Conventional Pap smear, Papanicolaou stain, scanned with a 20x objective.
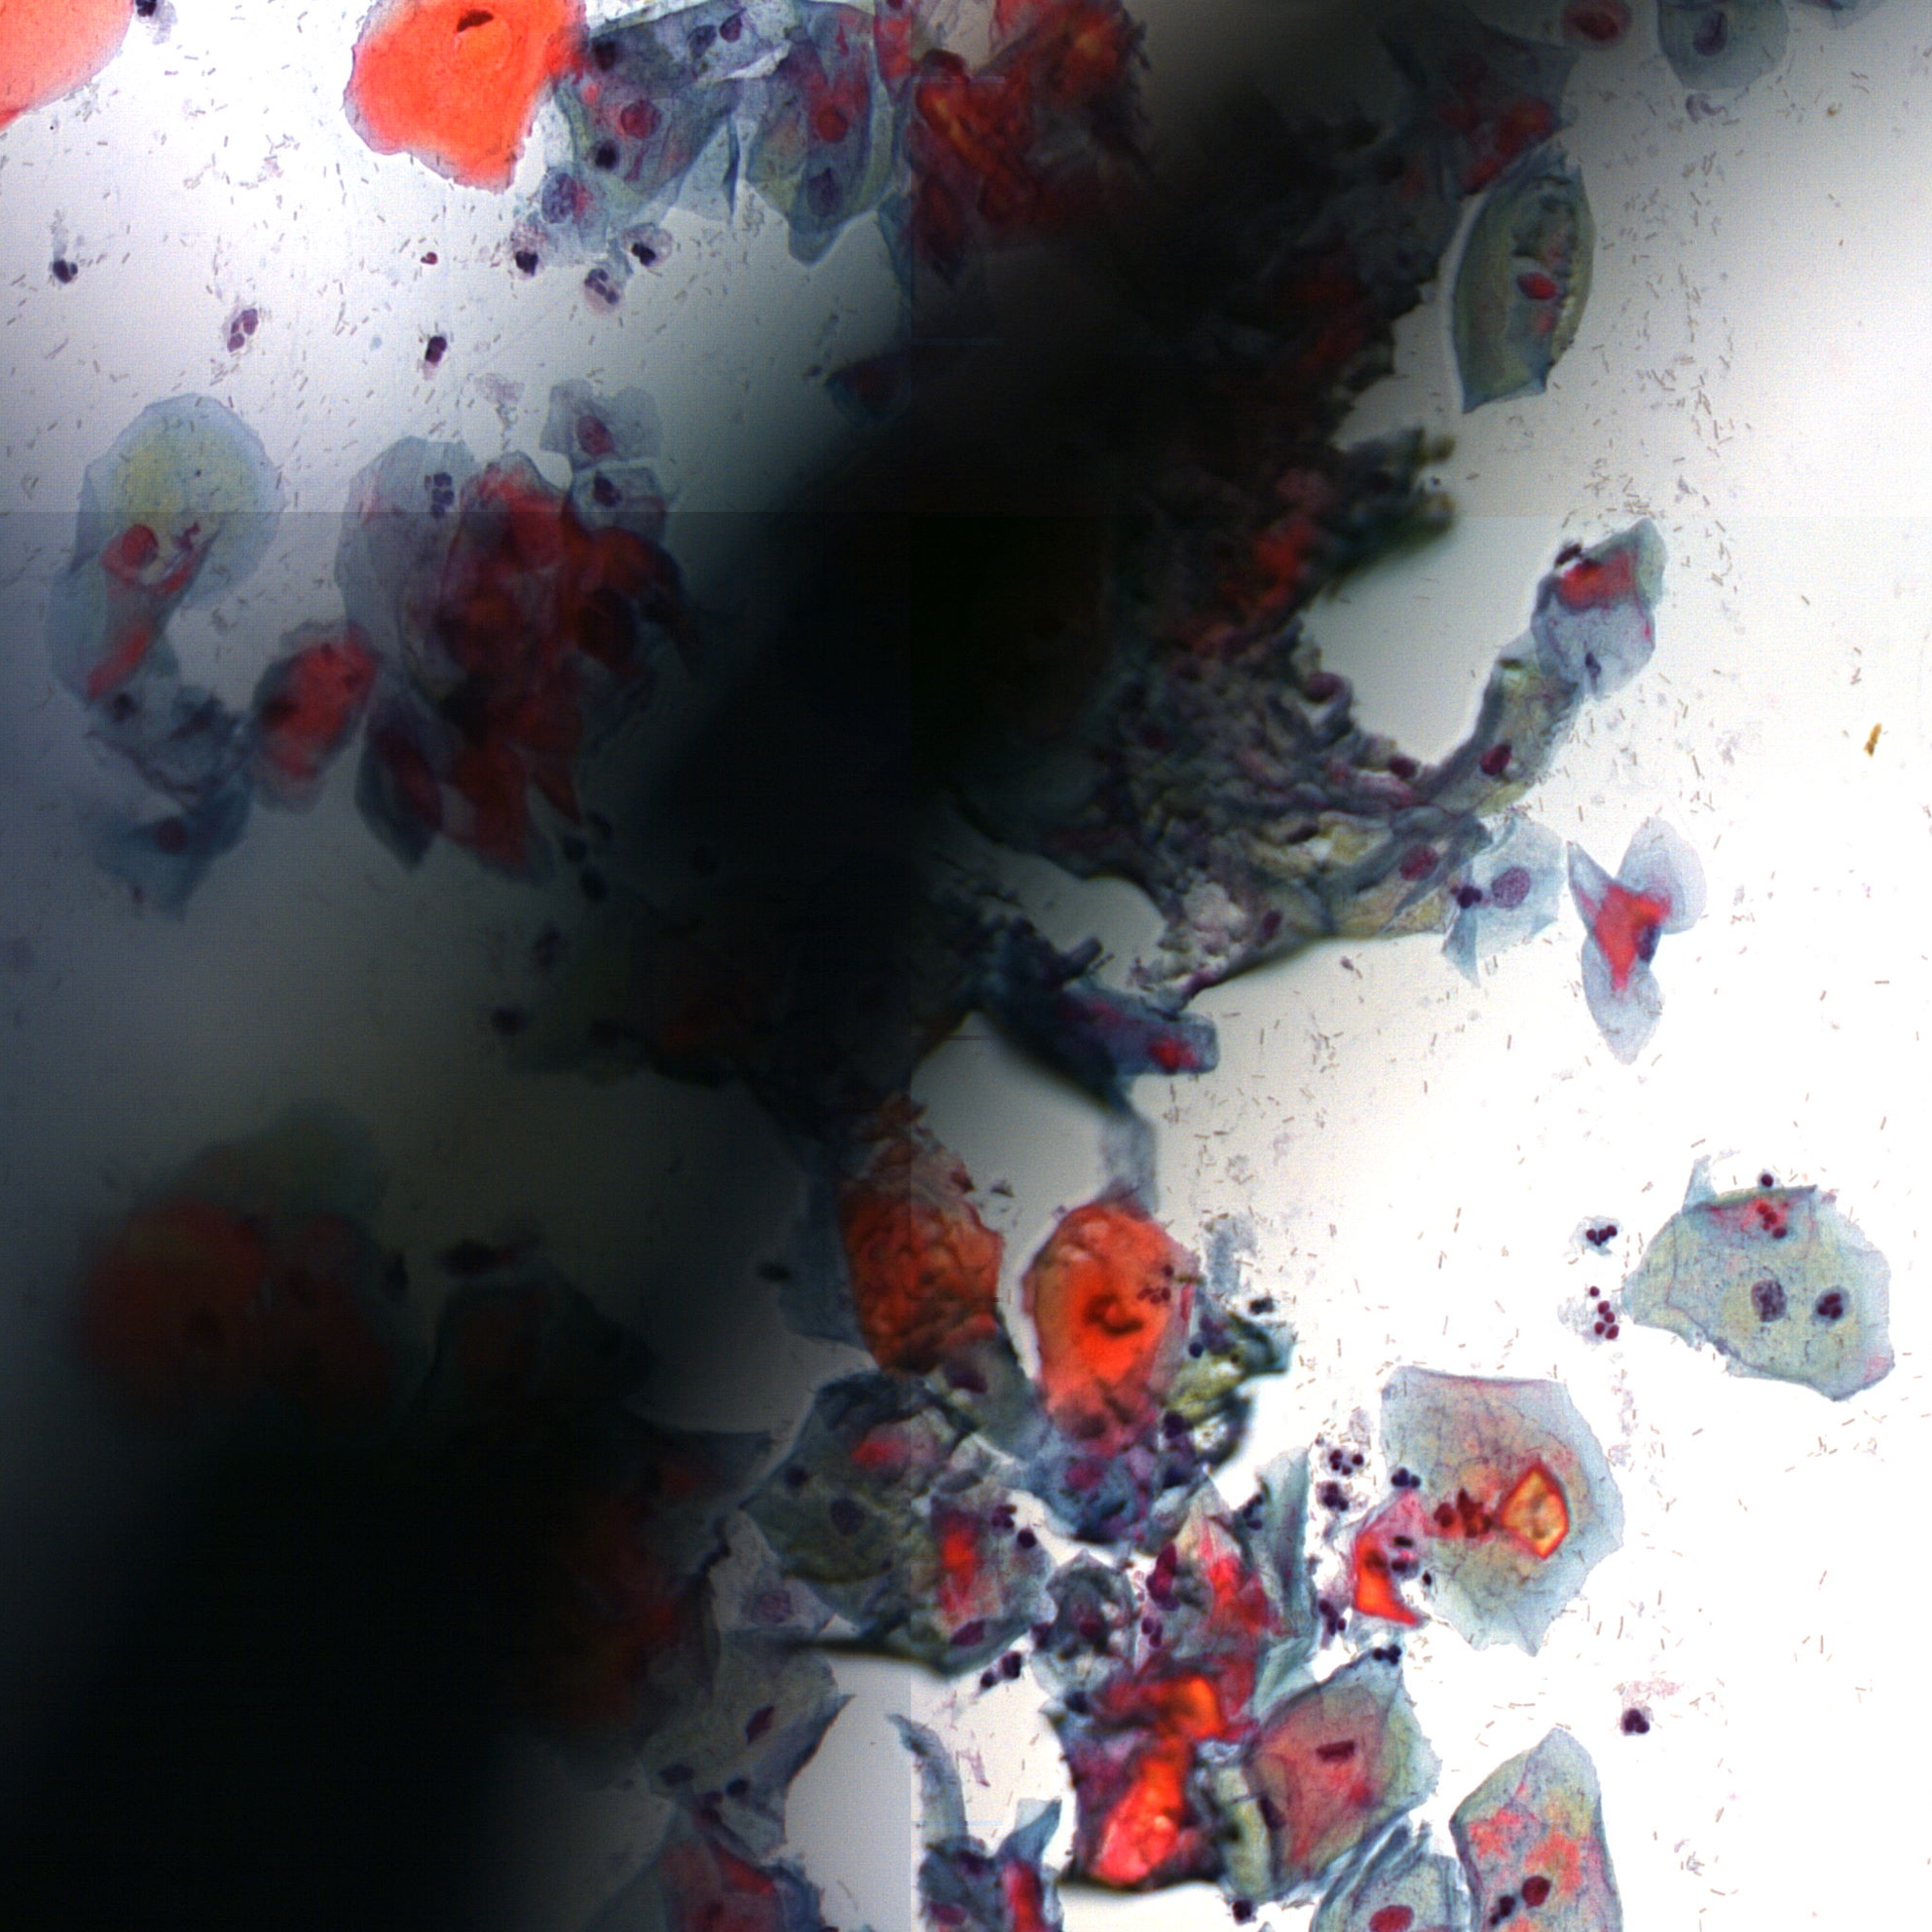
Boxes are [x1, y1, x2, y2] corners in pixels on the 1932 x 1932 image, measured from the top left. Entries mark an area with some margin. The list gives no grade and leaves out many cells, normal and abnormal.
Epithelial cell abnormality: [1416, 779, 1620, 997]
Unsuitable for assessment: [0, 0, 246, 161]; [1438, 458, 1744, 781]; [735, 1107, 1078, 1435]; [937, 1114, 1287, 1508]; [1290, 1282, 1689, 1651]; [848, 1453, 1061, 1663]; [1073, 1452, 1388, 1742]; [0, 1478, 193, 1792]